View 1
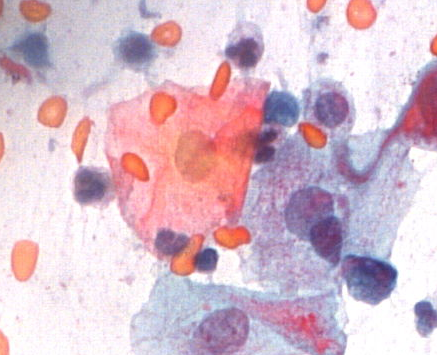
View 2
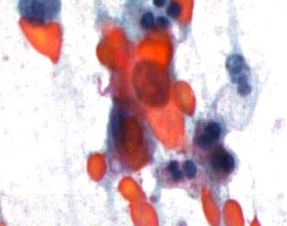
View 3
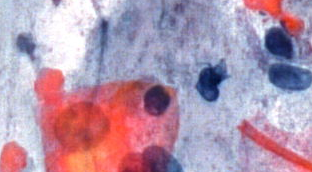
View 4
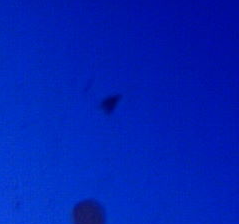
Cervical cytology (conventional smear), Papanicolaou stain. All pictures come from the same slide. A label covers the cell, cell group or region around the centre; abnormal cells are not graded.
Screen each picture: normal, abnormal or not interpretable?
View 1: abnormal epithelial cells
View 2: abnormal epithelial cells
View 3: abnormal epithelial cells
View 4: not suitable for evaluation